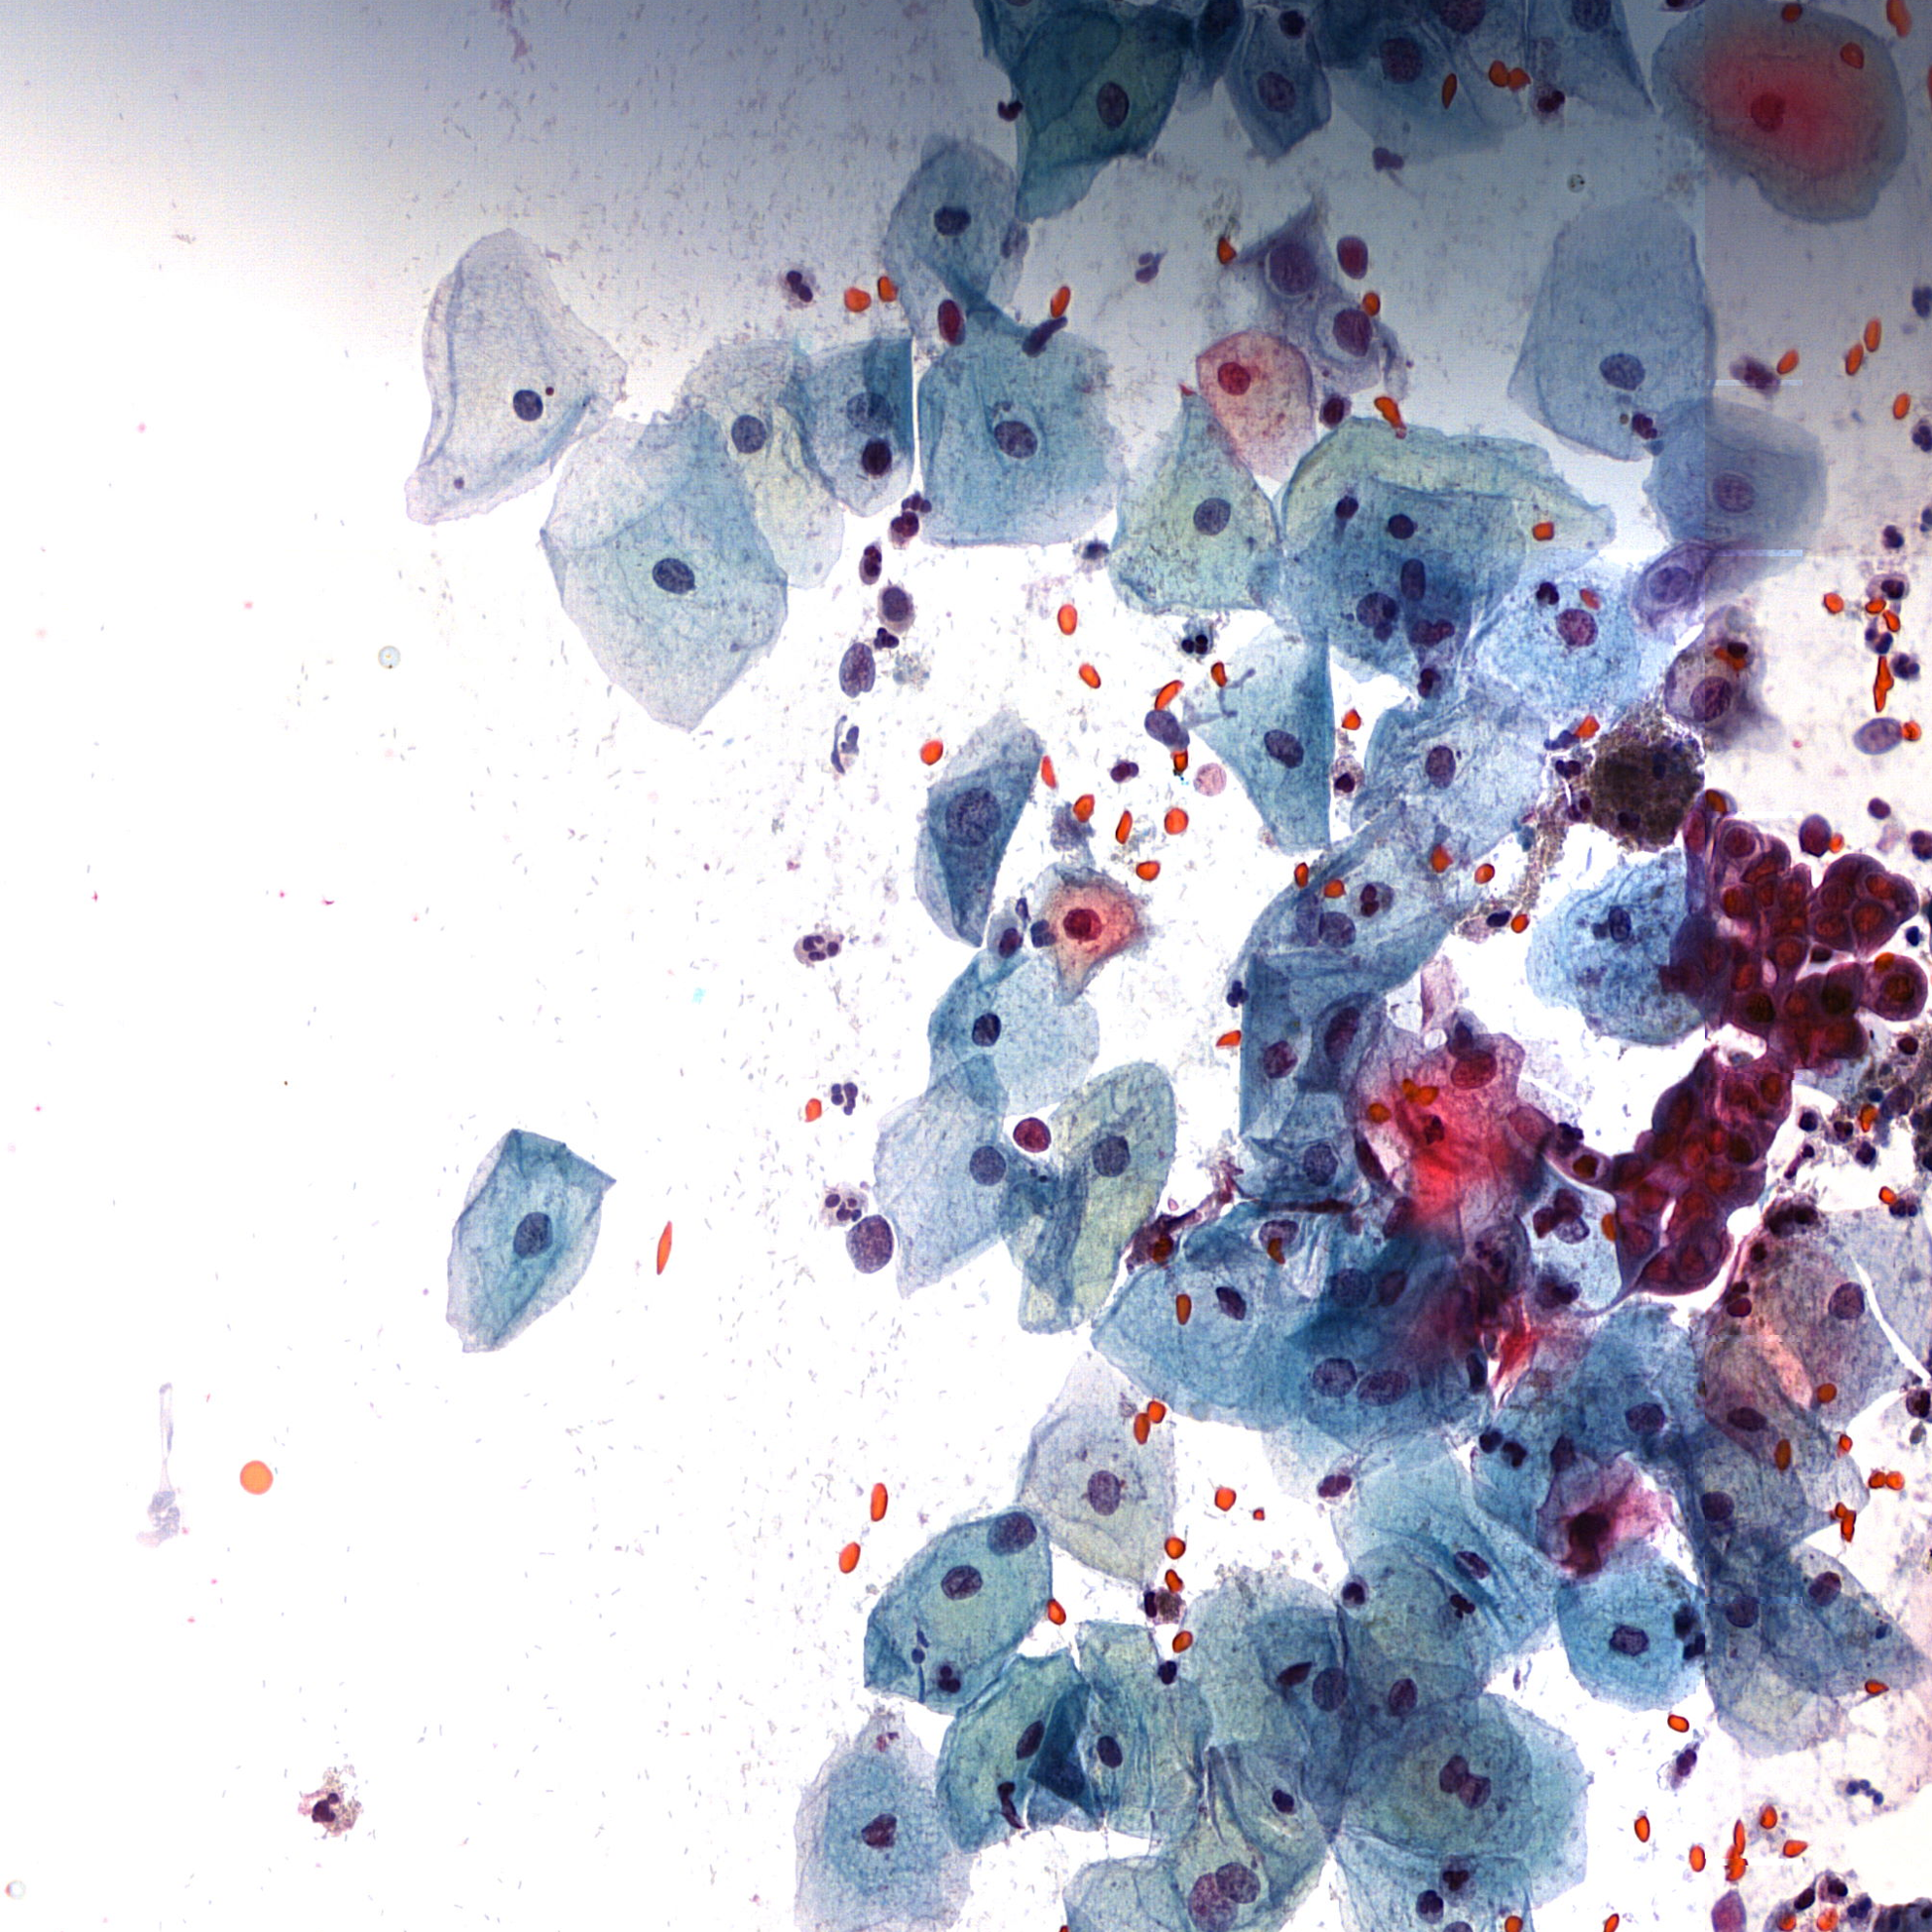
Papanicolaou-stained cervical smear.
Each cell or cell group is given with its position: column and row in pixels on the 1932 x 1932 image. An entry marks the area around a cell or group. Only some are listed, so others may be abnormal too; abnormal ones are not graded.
1. Epithelial cell abnormality: column 1420, row 298
2. Normal cells (NILM): column 525, row 1234
3. Normal cells (NILM): column 1049, row 1269
4. Normal cells (NILM): column 1763, row 1312
5. Normal cells (NILM): column 1916, row 1735
6. Epithelial cell abnormality: column 1168, row 1903